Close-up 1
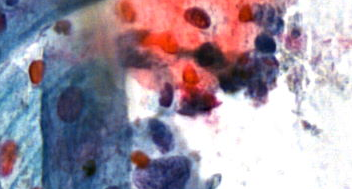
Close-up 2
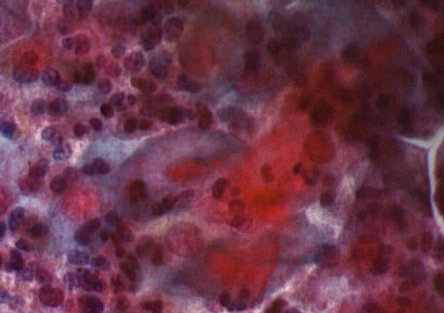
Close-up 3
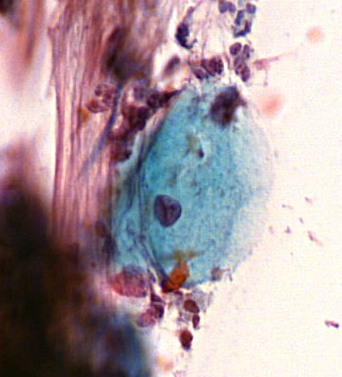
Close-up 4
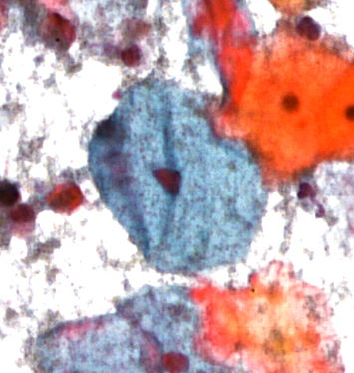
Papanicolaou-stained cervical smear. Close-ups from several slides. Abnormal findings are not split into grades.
{"close-up_1": "normal cells (NILM)", "close-up_2": "not interpretable", "close-up_3": "normal cells (NILM)", "close-up_4": "normal cells (NILM)"}